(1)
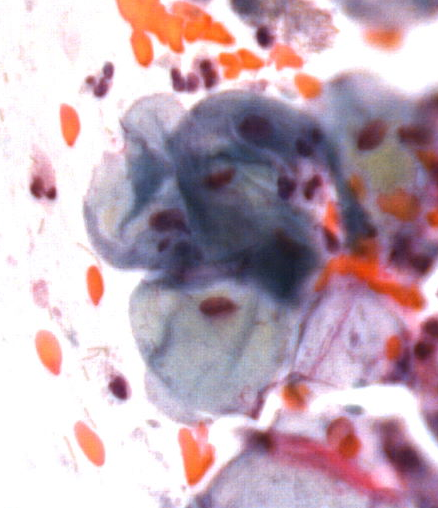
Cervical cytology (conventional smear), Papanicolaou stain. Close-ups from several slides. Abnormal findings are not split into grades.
Screening result: not suitable for evaluation
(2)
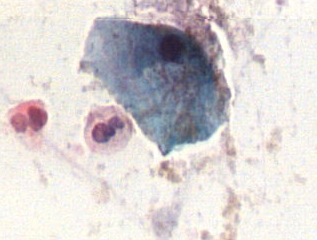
Screening result: no epithelial abnormality (NILM)